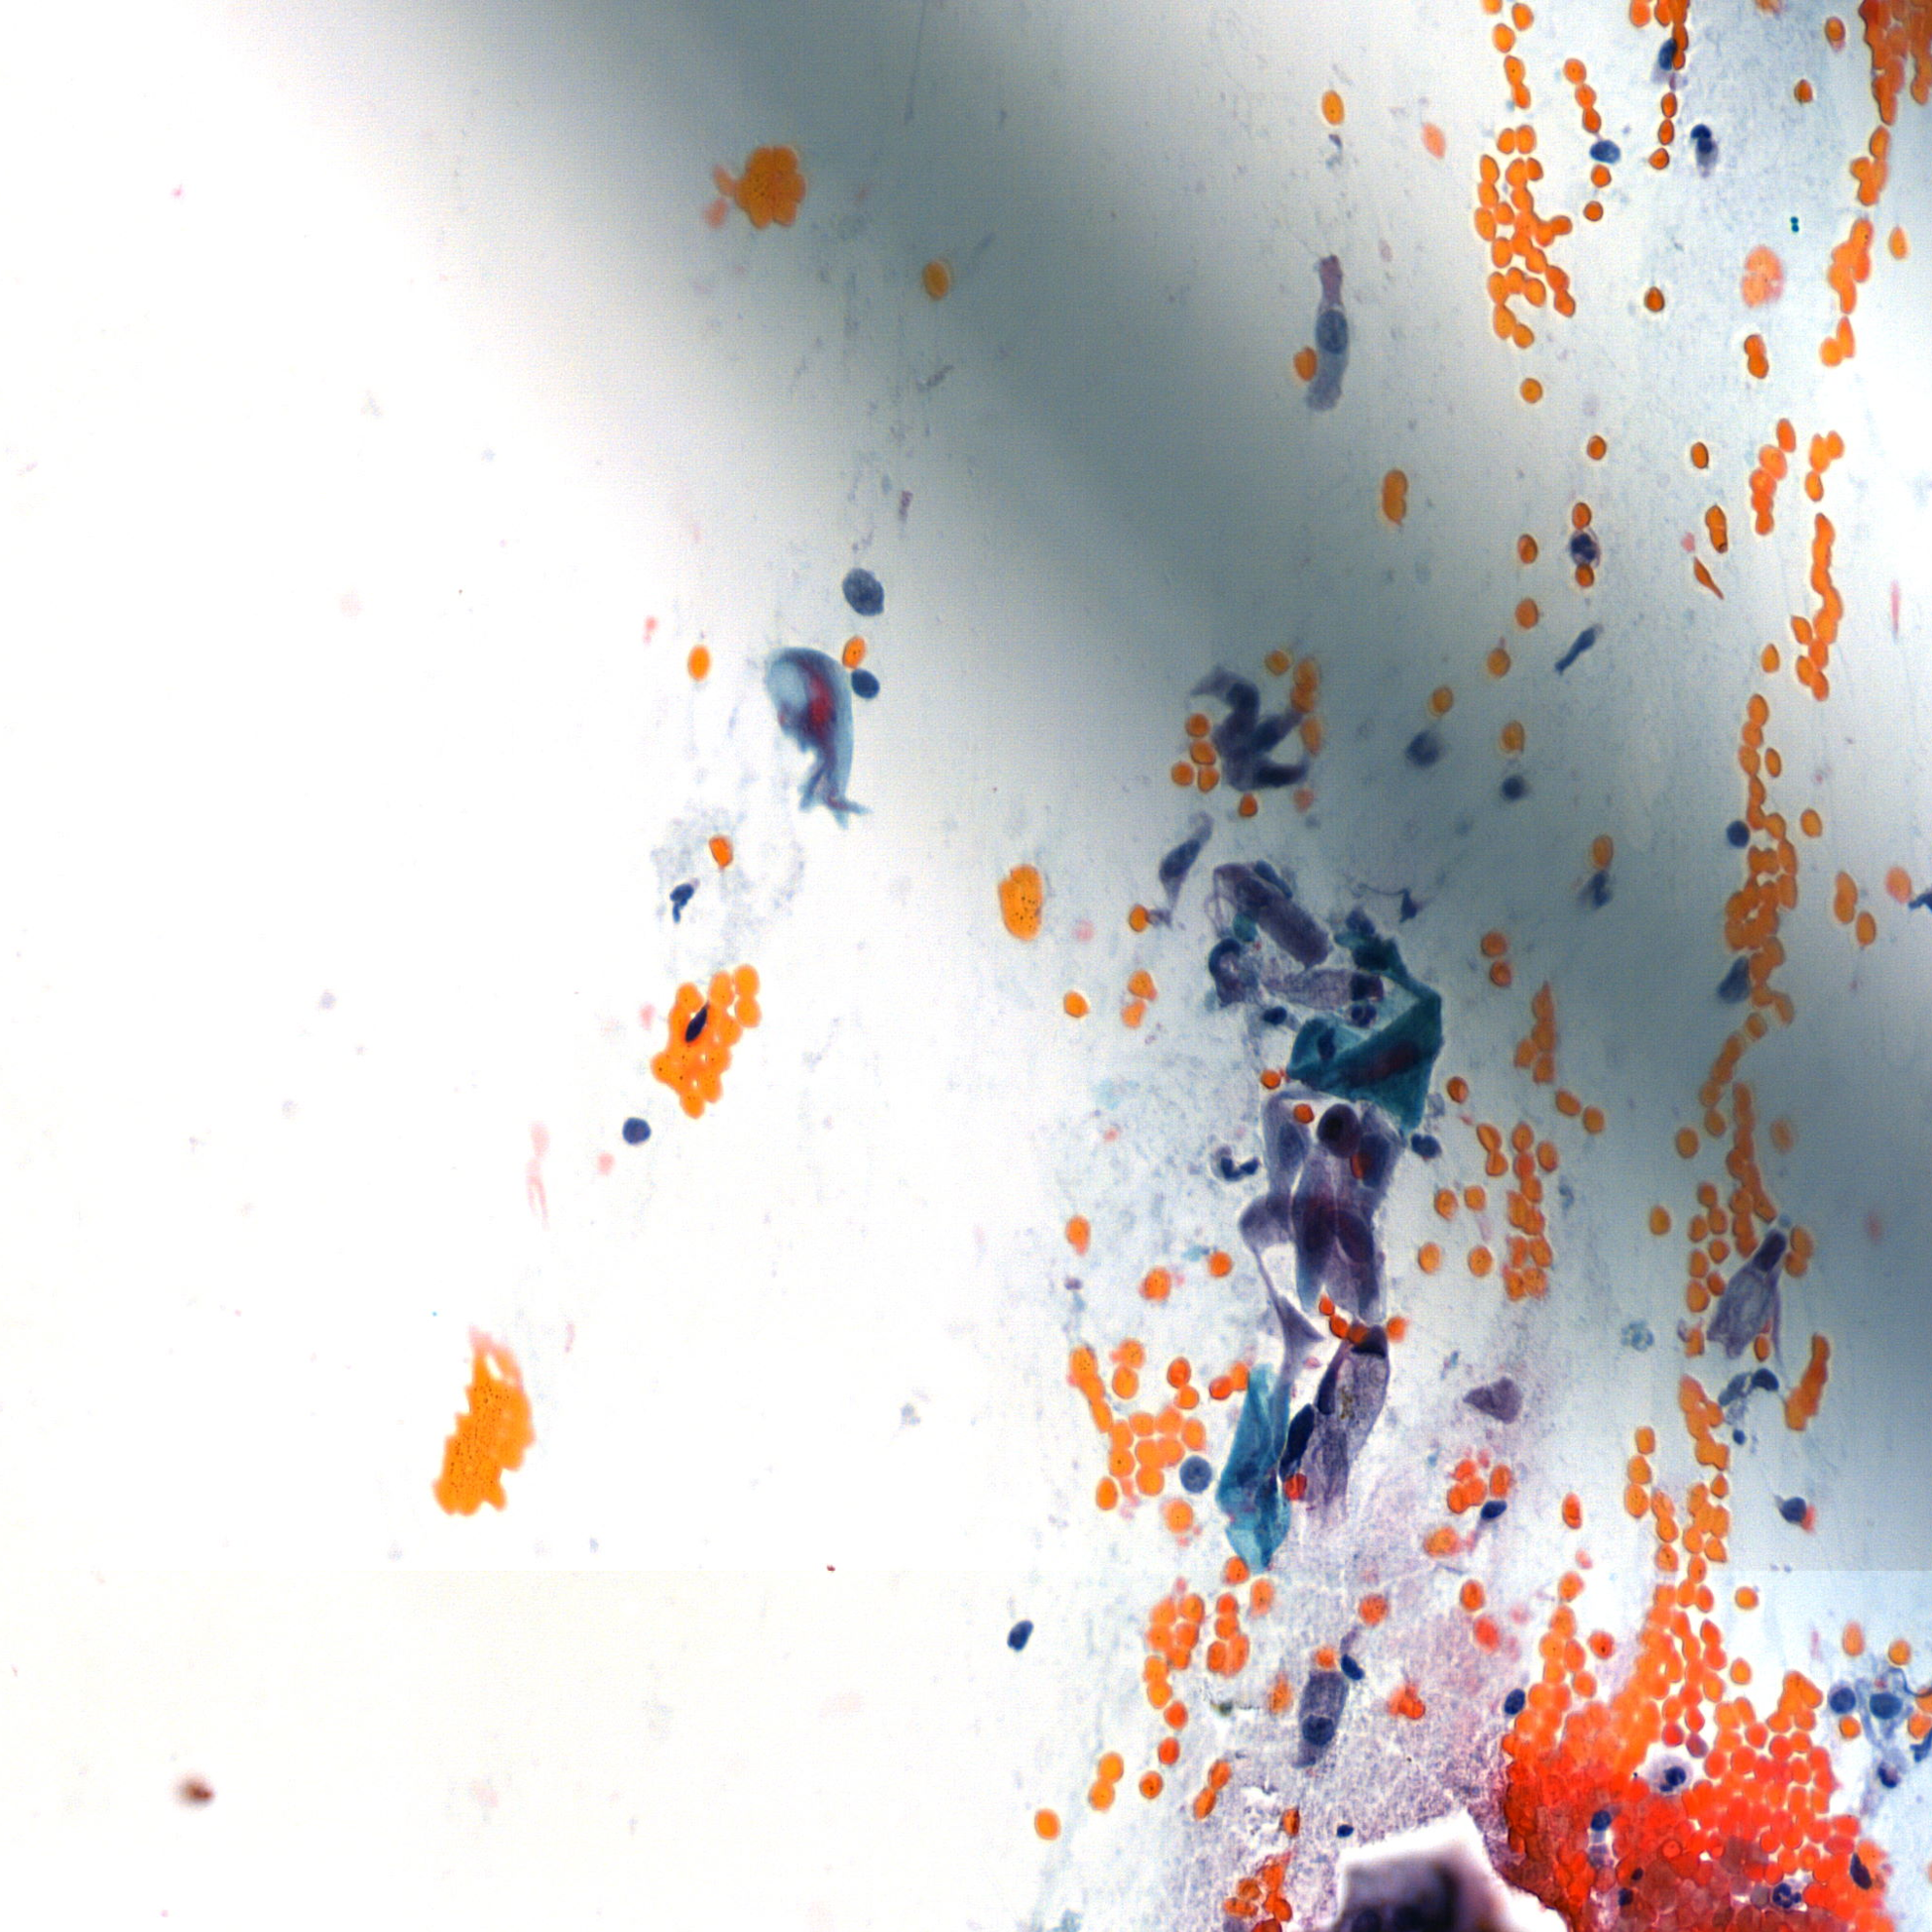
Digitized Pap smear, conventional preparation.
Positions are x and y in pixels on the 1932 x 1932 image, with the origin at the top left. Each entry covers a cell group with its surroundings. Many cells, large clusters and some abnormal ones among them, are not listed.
Abnormal epithelial cells: x=1360, y=1073
Negative for intraepithelial lesion or malignancy (NILM): x=1261, y=760; x=1185, y=1454; x=1654, y=1766